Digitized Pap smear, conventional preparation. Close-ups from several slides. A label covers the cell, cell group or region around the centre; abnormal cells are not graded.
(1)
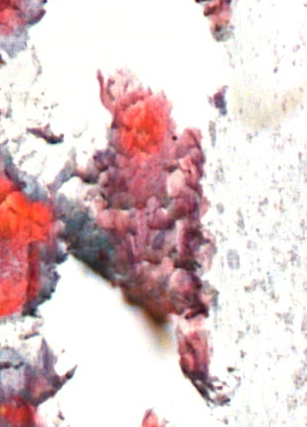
Not suitable for evaluation.
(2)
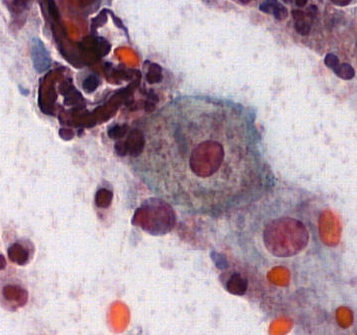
Interpretation: abnormal cells (epithelial cell abnormality).
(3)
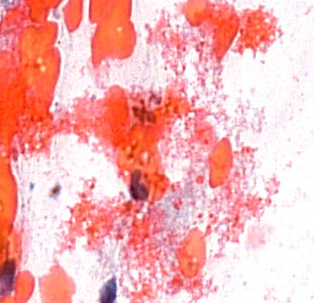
Seen here: not suitable for evaluation.
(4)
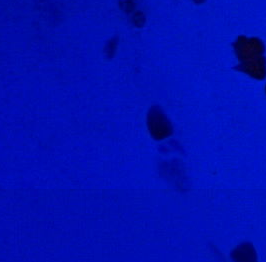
Not suitable for evaluation.
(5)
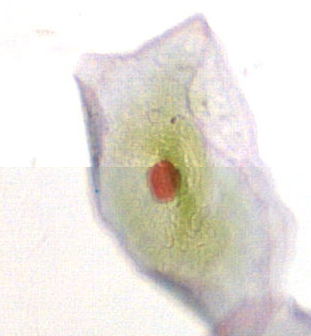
Interpretation: no epithelial abnormality (NILM).
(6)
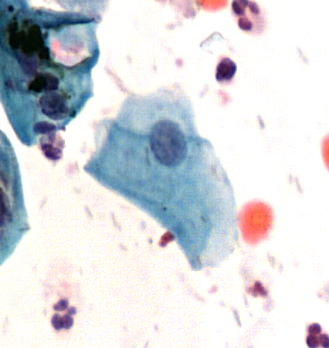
Read as no epithelial abnormality (NILM).